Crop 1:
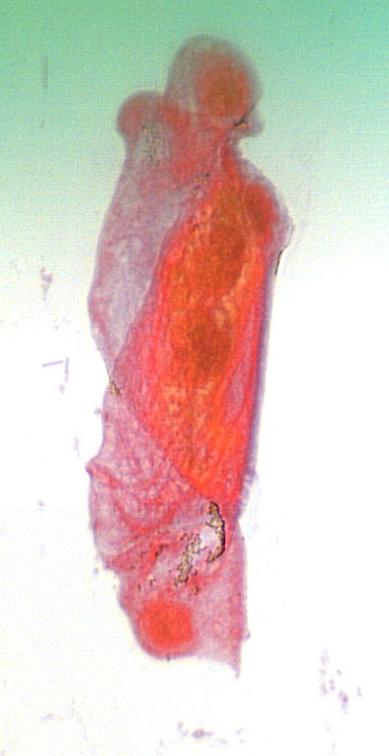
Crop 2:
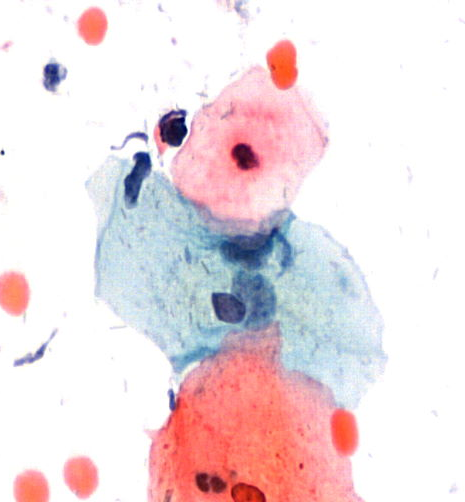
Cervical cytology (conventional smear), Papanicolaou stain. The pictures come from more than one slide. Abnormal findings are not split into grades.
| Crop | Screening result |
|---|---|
| 1 | not interpretable |
| 2 | normal, NILM |